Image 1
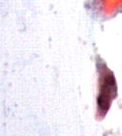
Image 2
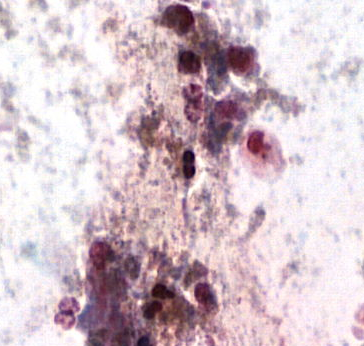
Digitized Pap smear, conventional preparation.
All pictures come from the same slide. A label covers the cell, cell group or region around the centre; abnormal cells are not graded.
{"image_1": "not interpretable", "image_2": "not interpretable"}